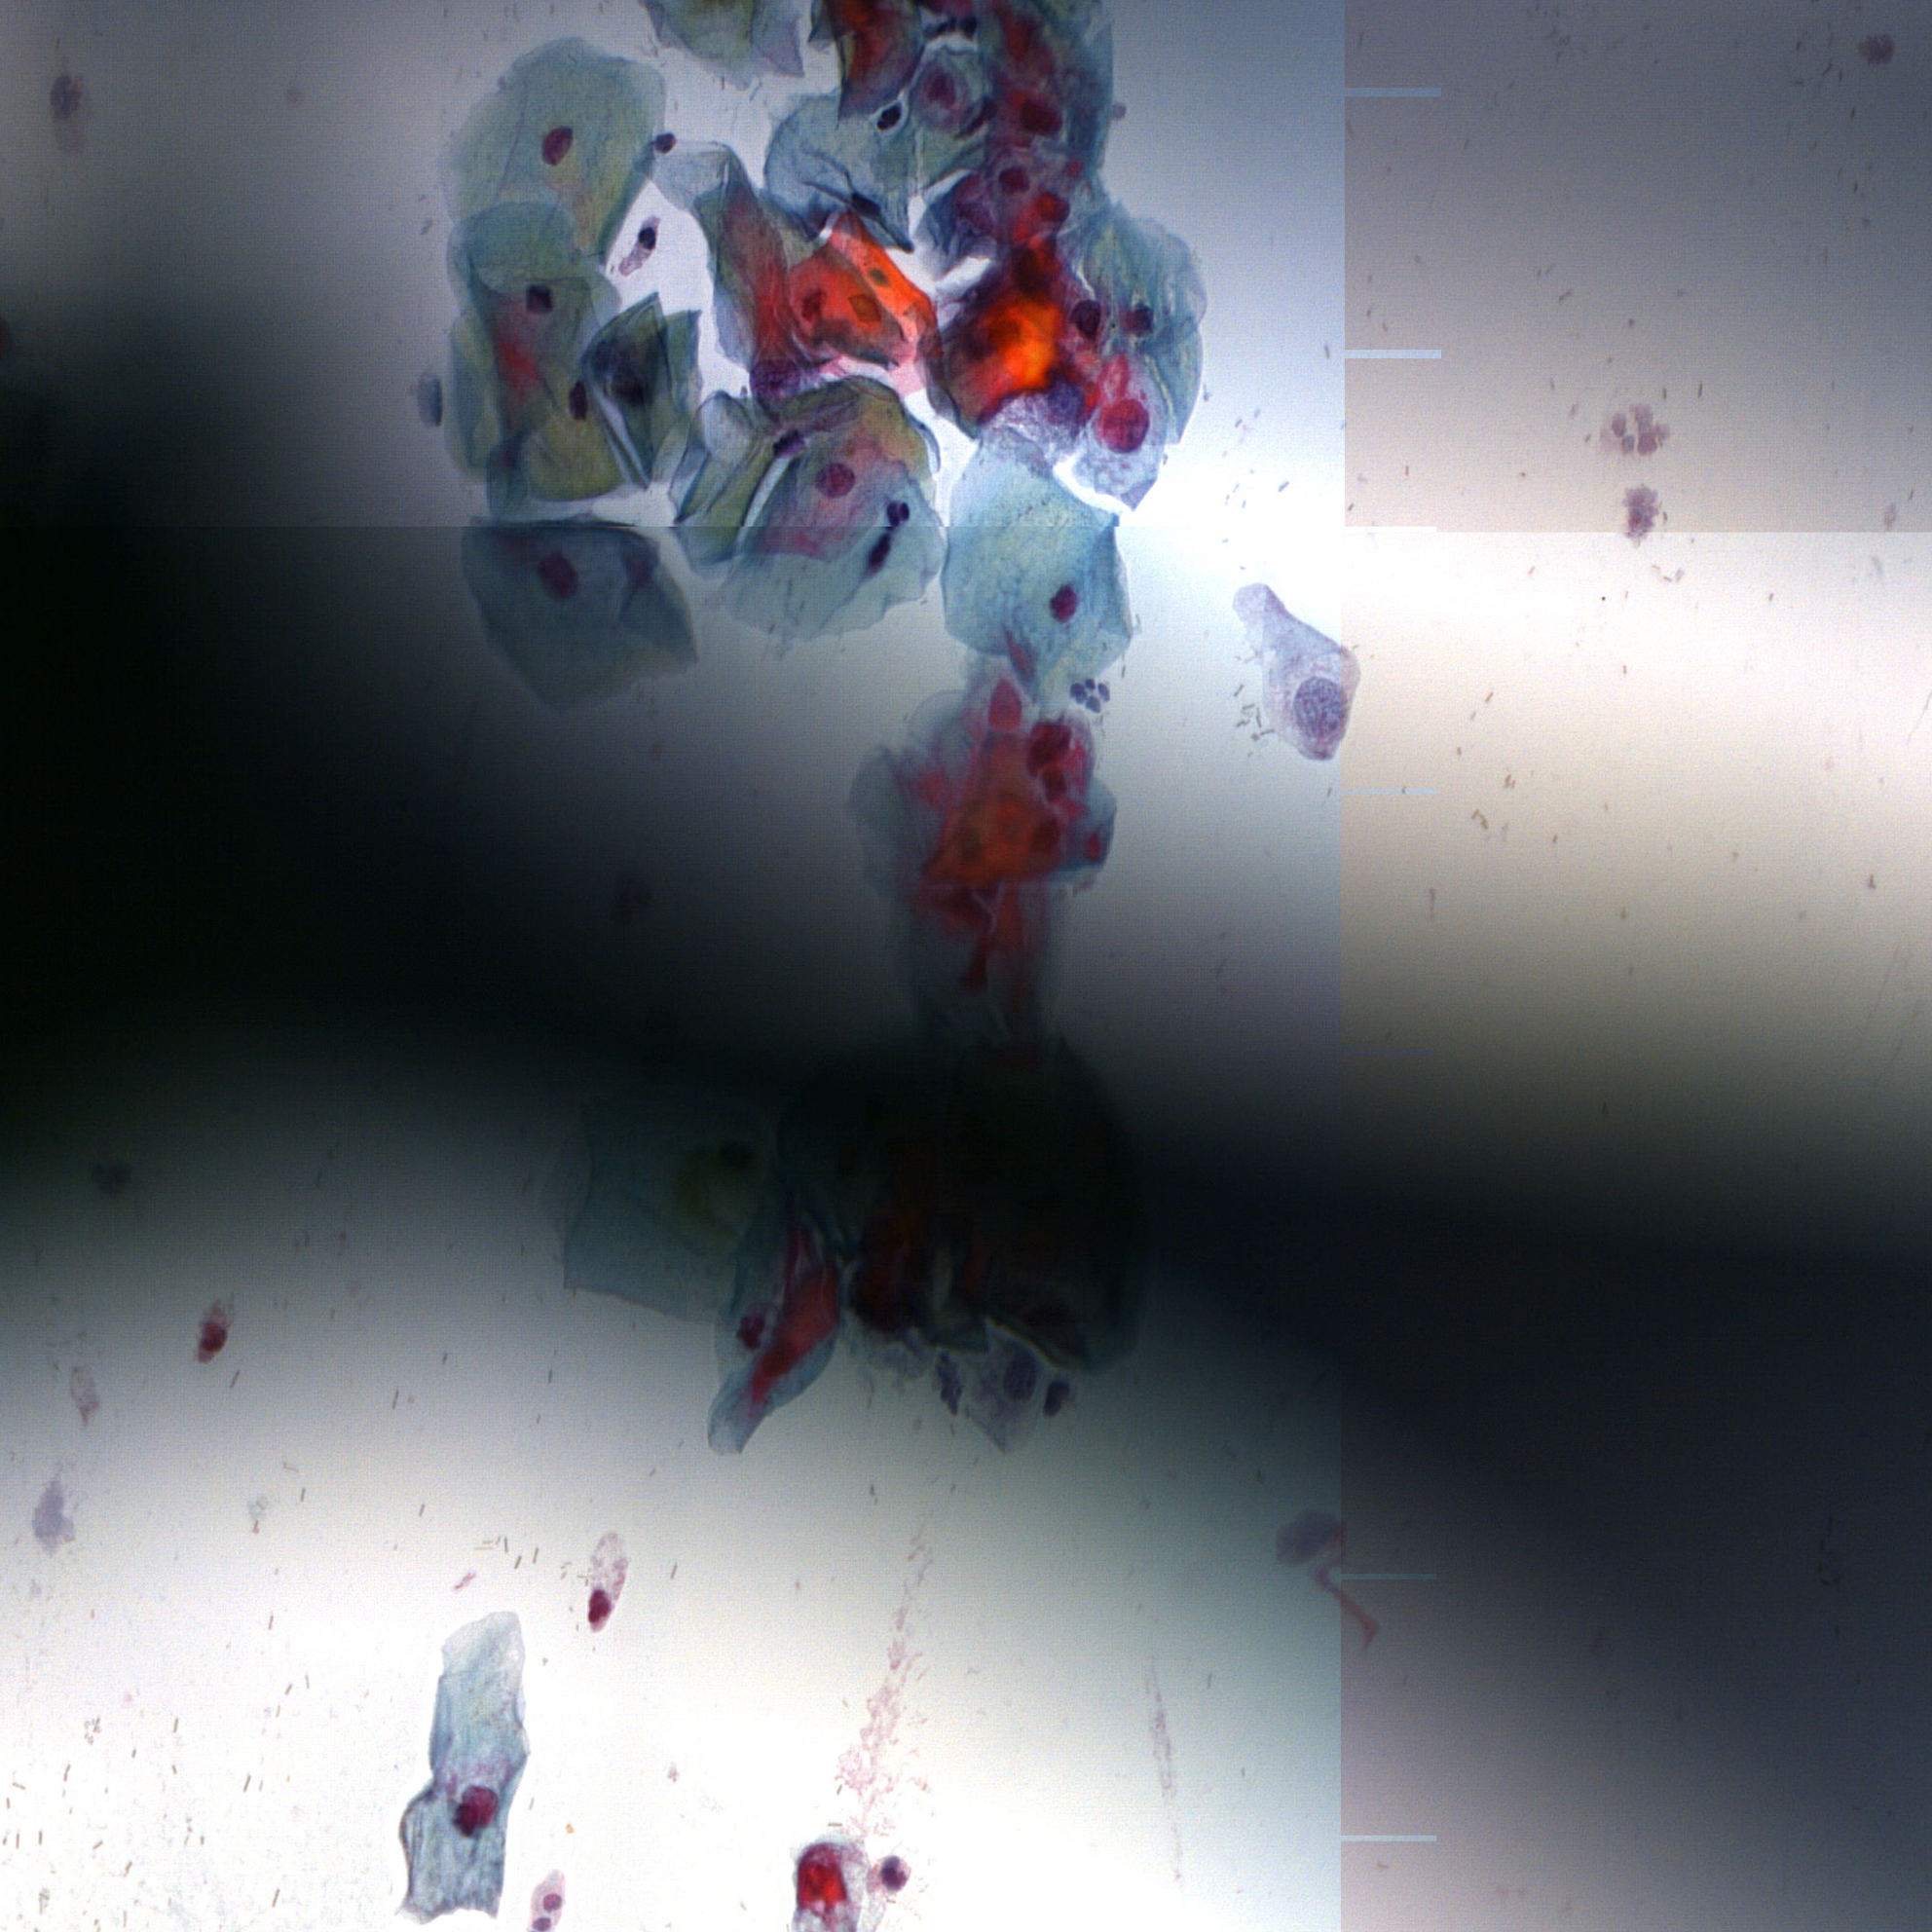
Conventional Pap smear, Papanicolaou stain, scanned with a 20x objective.
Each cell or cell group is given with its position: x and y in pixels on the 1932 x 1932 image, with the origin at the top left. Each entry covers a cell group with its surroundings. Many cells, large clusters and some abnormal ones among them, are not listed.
Unsuitable for assessment at x=803, y=143
No epithelial abnormality (NILM) at x=466, y=1773